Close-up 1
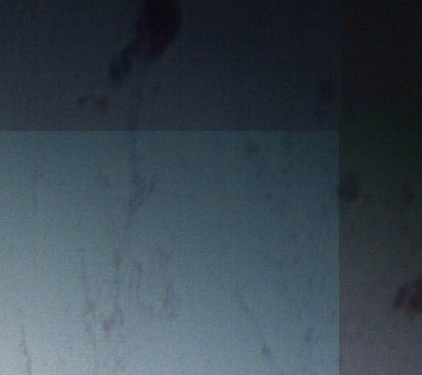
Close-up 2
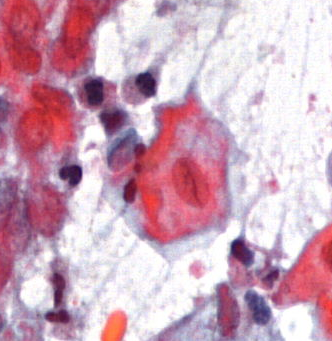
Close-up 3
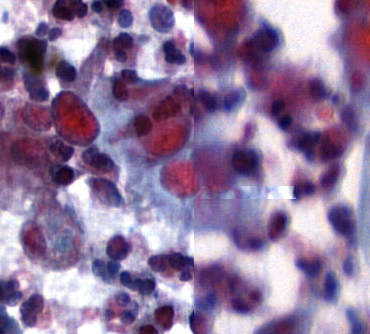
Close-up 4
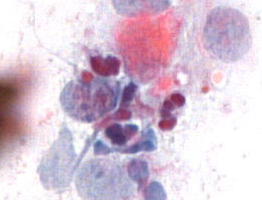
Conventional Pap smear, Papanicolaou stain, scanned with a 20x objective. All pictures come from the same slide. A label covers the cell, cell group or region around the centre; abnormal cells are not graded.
Close-up 1: not interpretable
Close-up 2: abnormal cells (epithelial cell abnormality)
Close-up 3: abnormal cells (epithelial cell abnormality)
Close-up 4: not interpretable